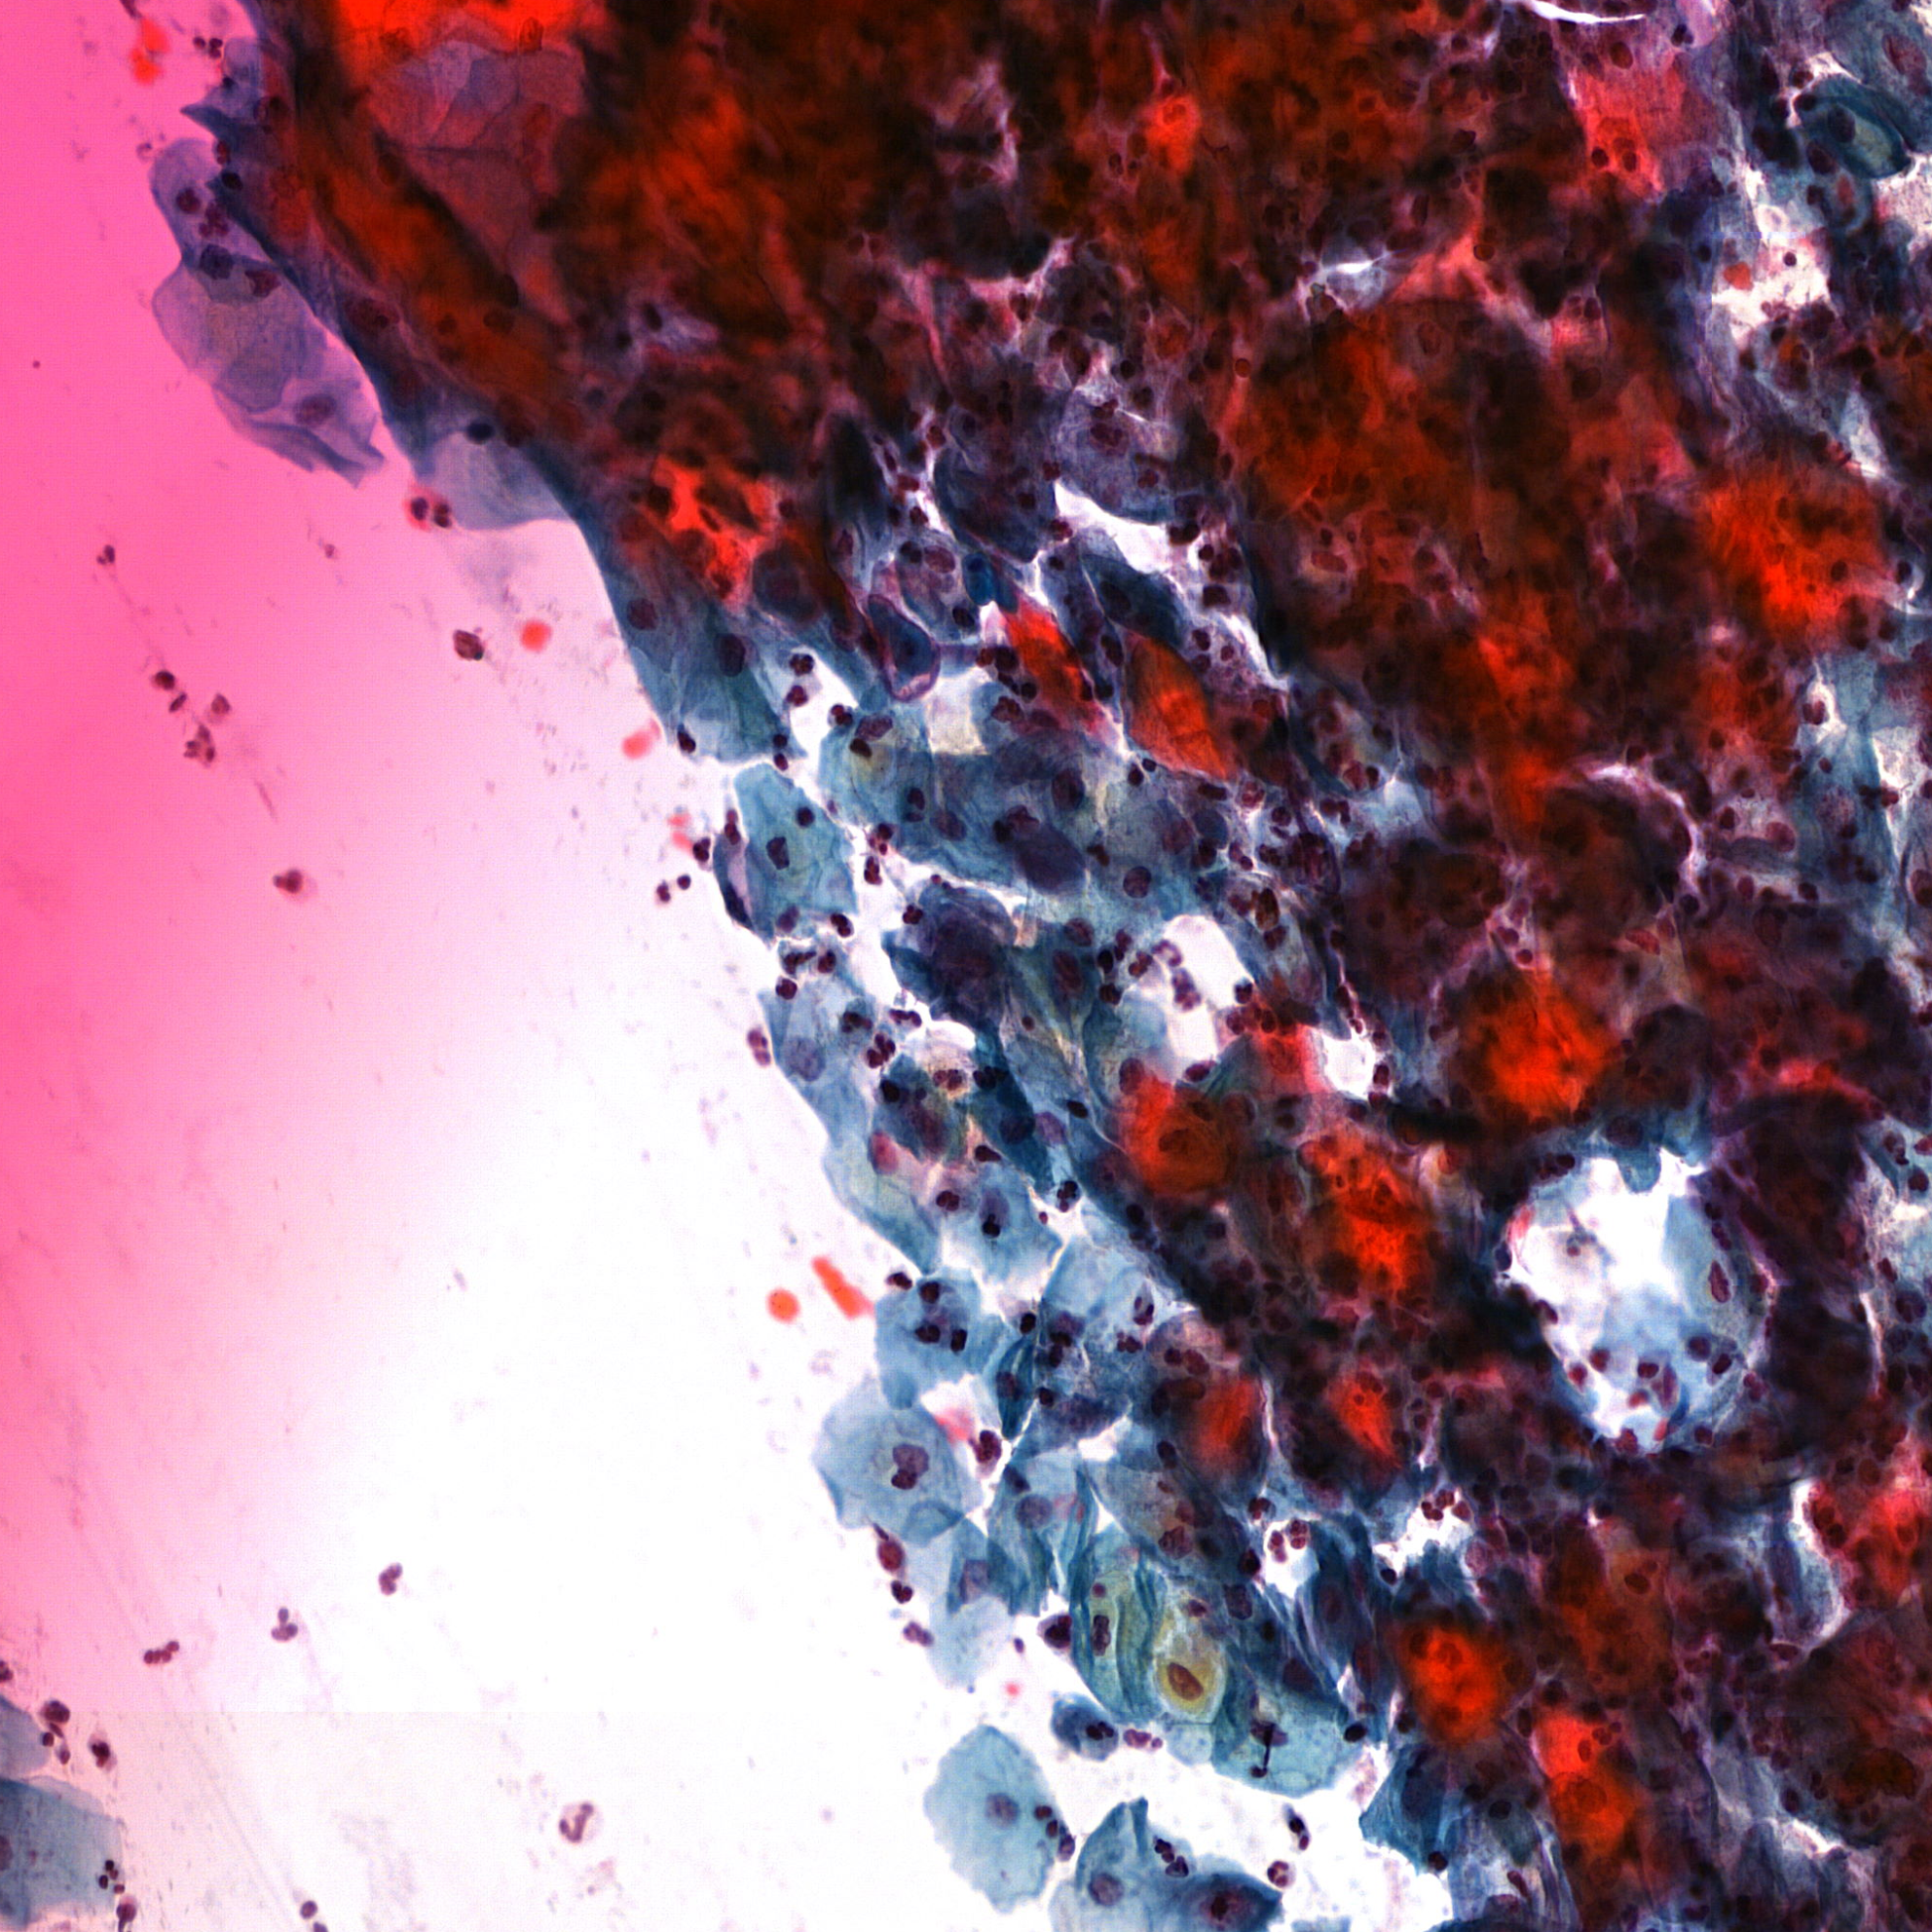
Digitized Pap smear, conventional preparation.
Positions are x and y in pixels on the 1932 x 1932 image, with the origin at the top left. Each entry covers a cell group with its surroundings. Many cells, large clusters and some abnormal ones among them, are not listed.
Negative for intraepithelial lesion or malignancy (NILM): x=709, y=668; x=885, y=773; x=785, y=855